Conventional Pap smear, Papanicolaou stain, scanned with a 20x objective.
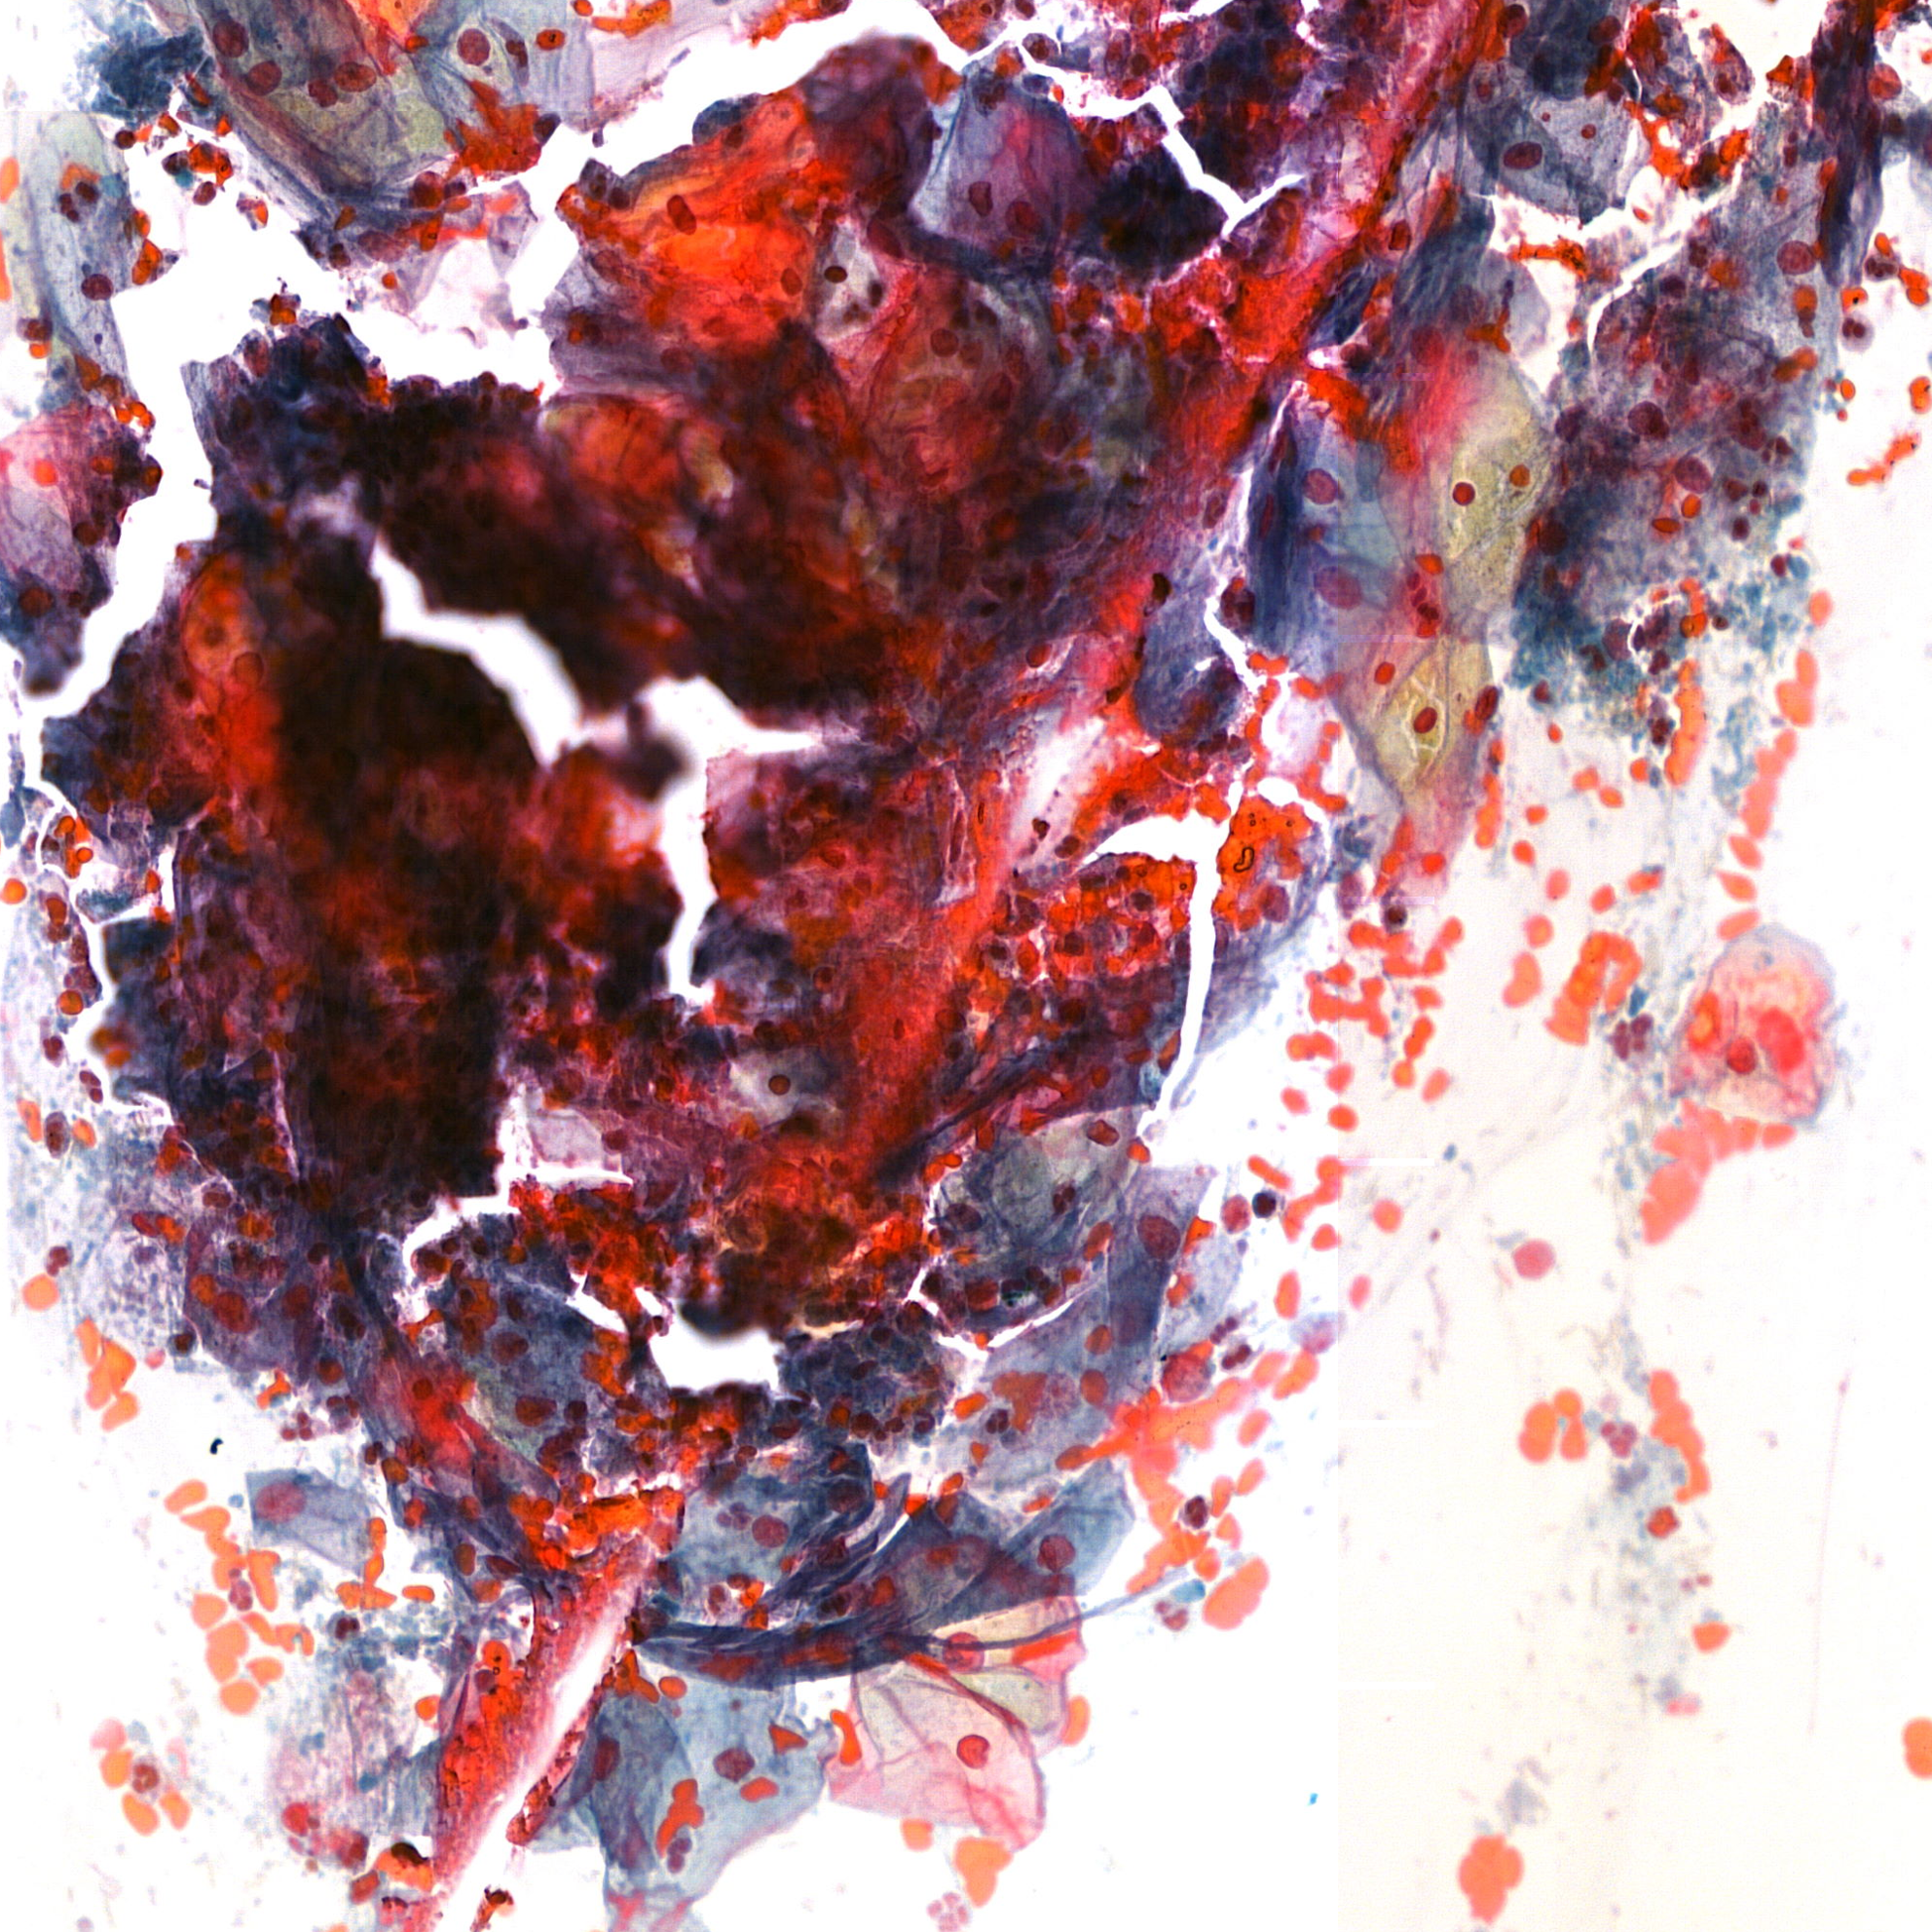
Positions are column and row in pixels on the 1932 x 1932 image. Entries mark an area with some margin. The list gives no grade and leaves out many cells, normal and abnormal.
Normal cells (NILM) at column 52, row 570
Normal cells (NILM) at column 310, row 1514